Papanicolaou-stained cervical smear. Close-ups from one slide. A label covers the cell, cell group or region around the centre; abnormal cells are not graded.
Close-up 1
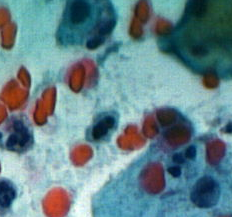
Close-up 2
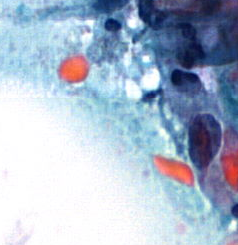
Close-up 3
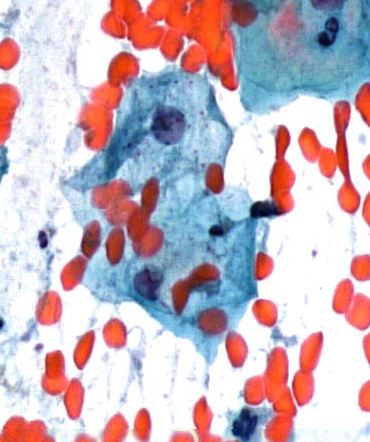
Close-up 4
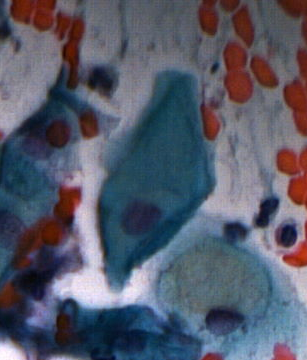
Close-up 1: unsuitable for assessment
Close-up 2: epithelial cell abnormality
Close-up 3: no epithelial abnormality (NILM)
Close-up 4: no epithelial abnormality (NILM)